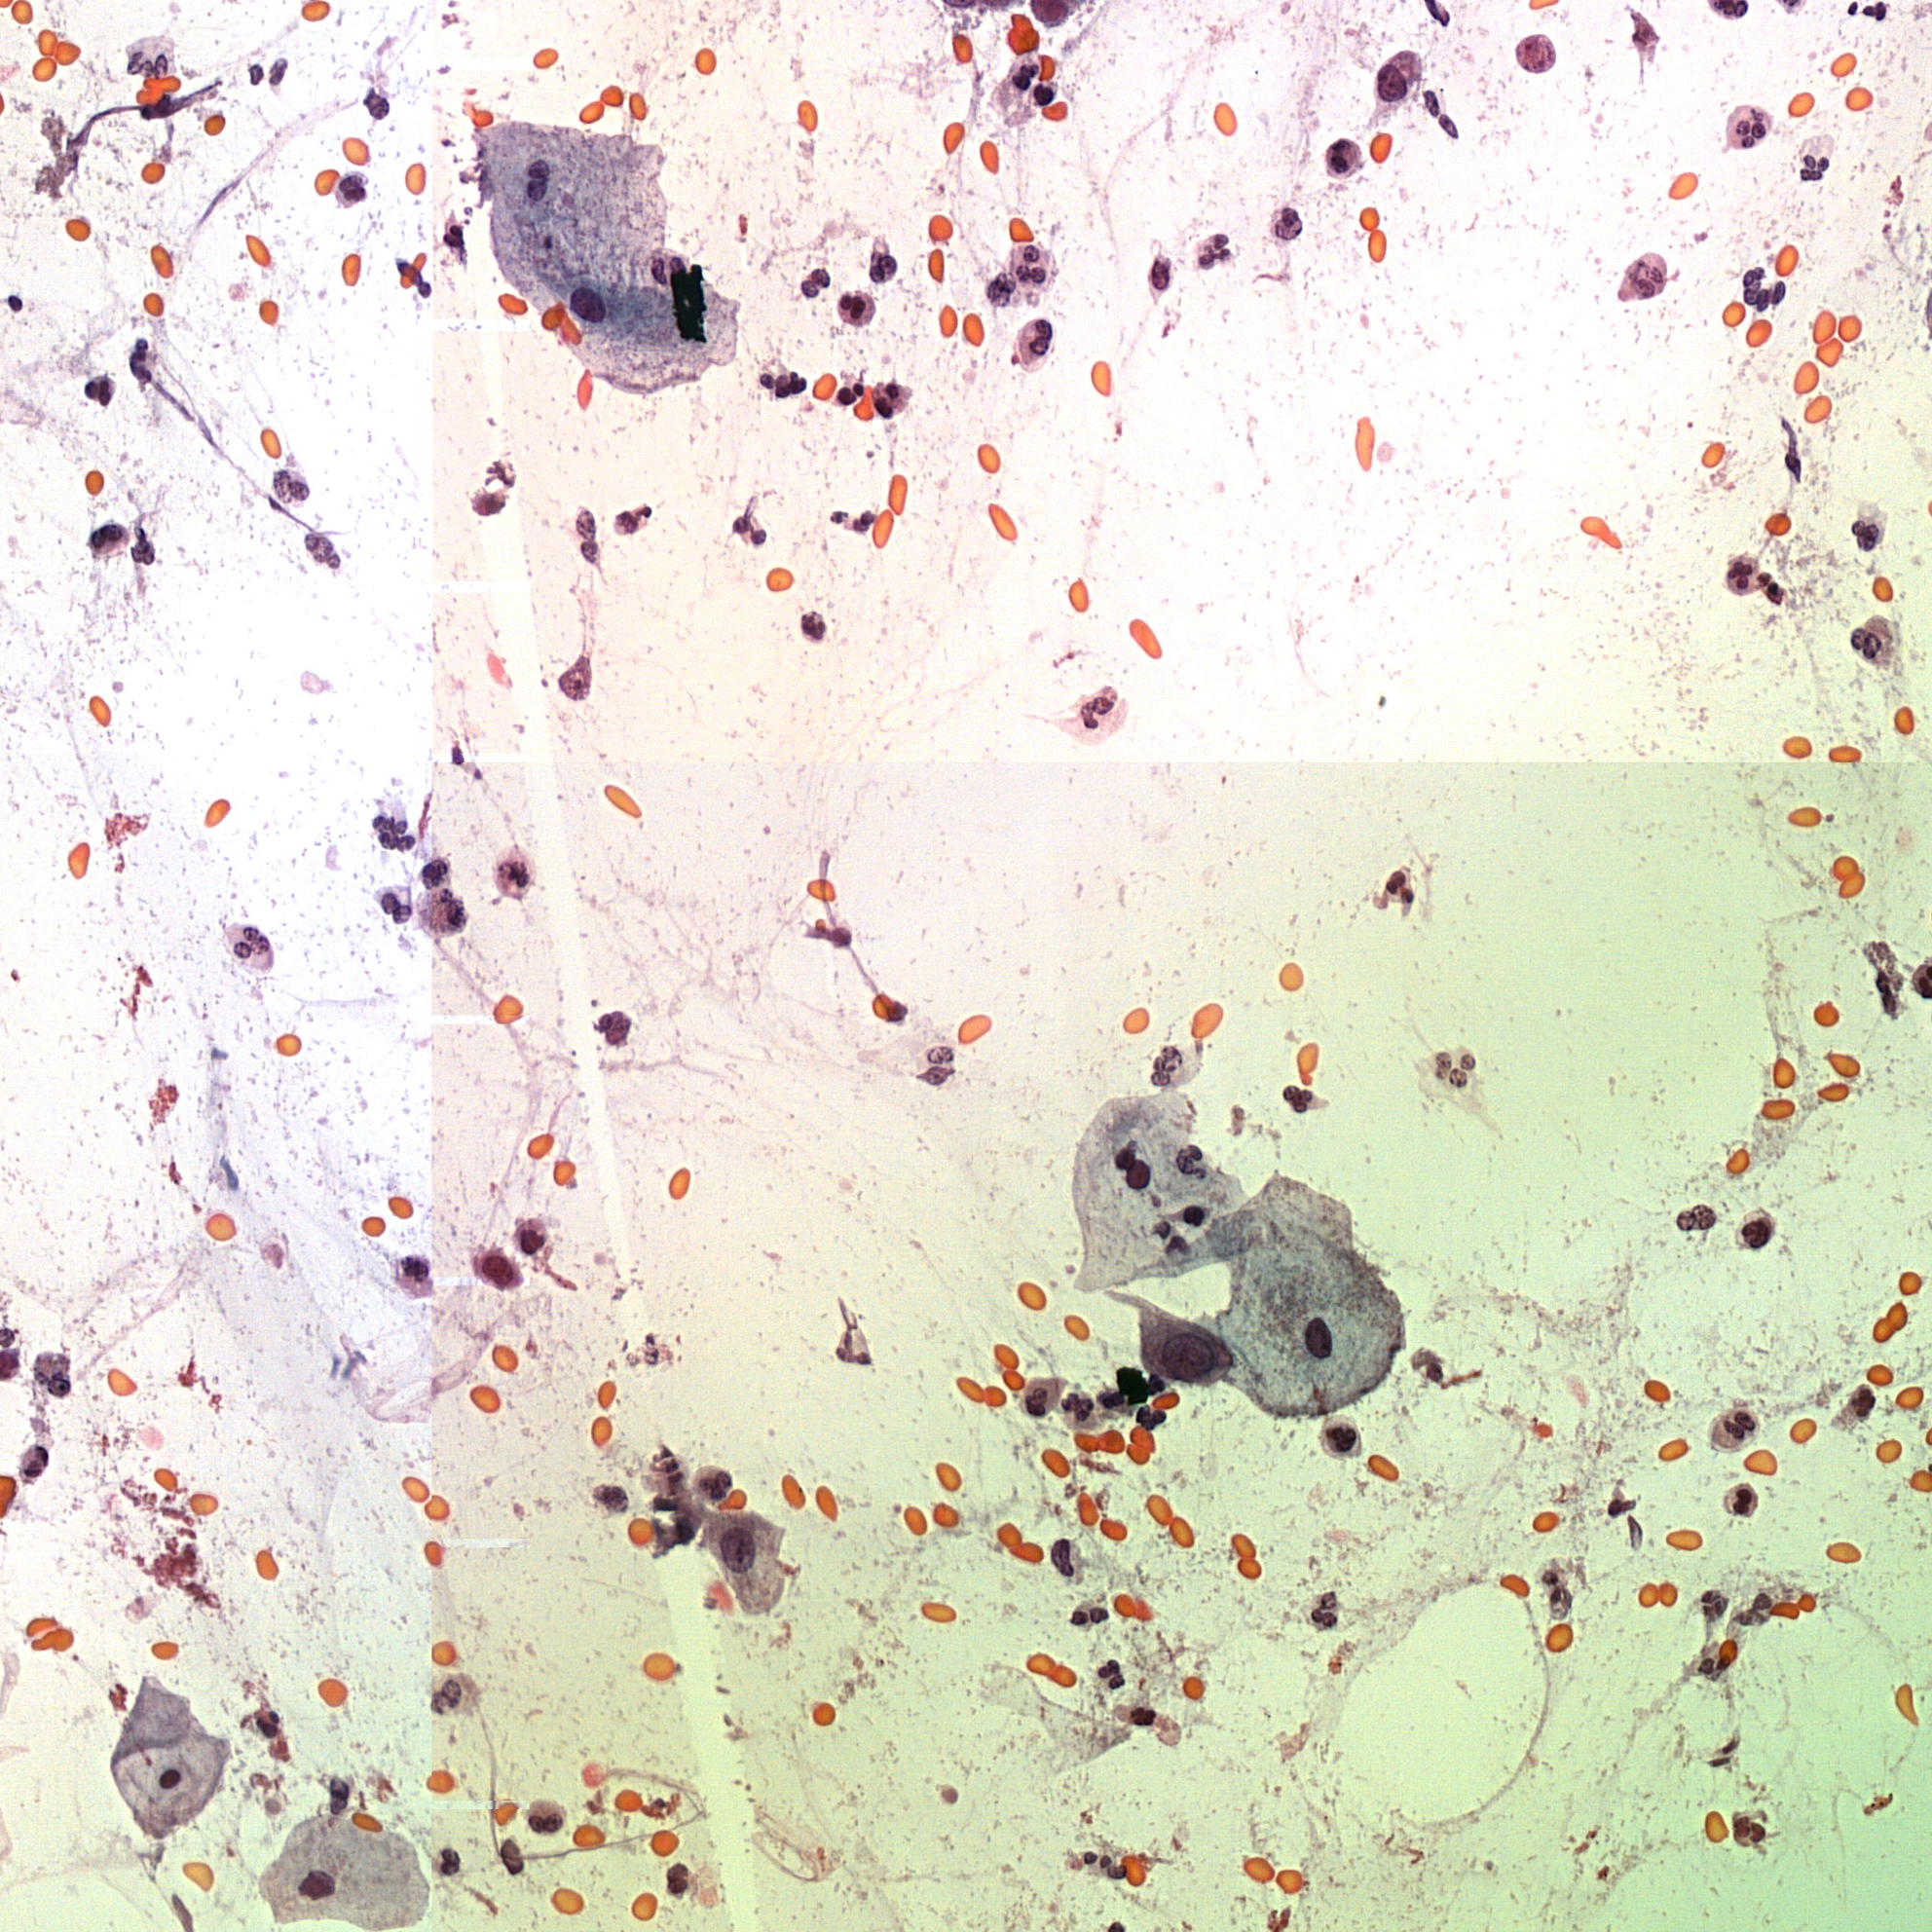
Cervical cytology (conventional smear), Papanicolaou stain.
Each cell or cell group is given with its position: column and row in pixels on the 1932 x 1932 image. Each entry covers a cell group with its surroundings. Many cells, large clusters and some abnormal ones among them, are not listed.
- column 598, row 256: normal cells (NILM)
- column 446, row 1224: normal cells (NILM)
- column 752, row 1553: abnormal cells (epithelial cell abnormality)
- column 171, row 1757: normal cells (NILM)
- column 338, row 1873: abnormal cells (epithelial cell abnormality)